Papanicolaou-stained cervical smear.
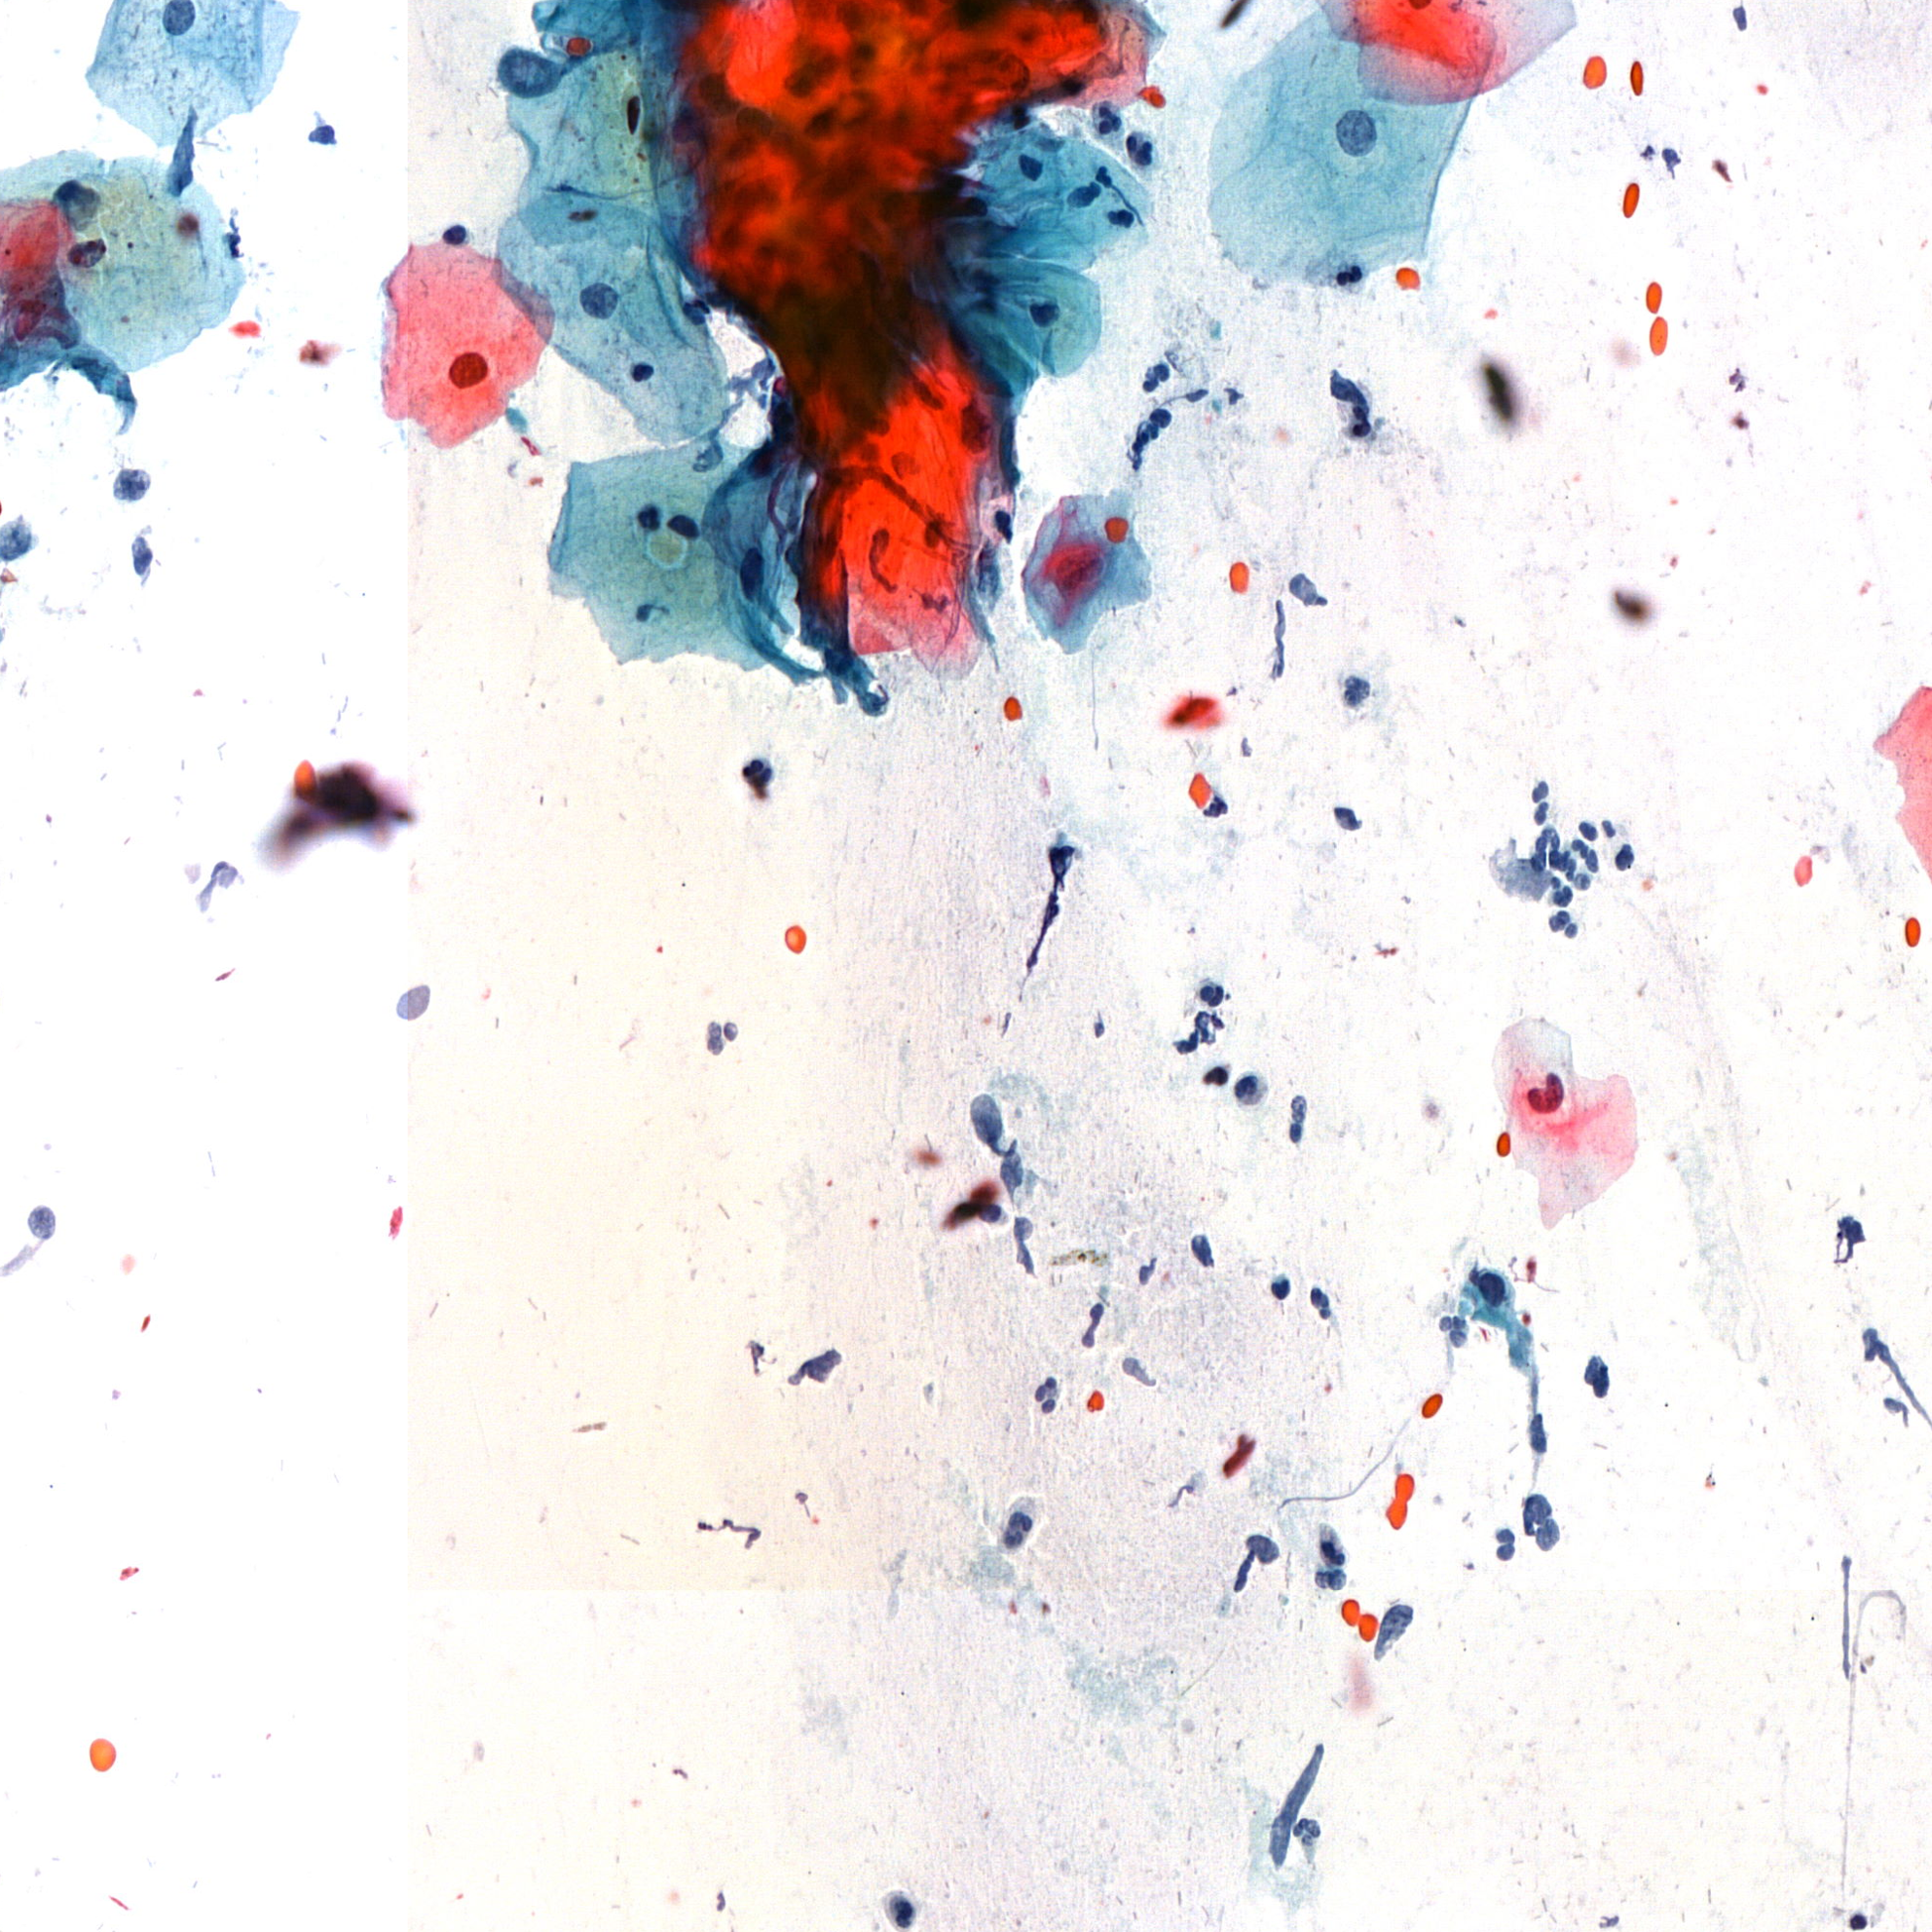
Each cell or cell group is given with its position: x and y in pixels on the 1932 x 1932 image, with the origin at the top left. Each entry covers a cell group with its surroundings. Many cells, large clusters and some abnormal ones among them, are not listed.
Normal, NILM: x=192, y=66; x=1346, y=188; x=1044, y=228; x=167, y=272